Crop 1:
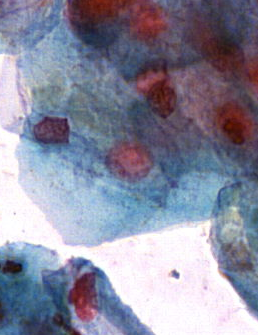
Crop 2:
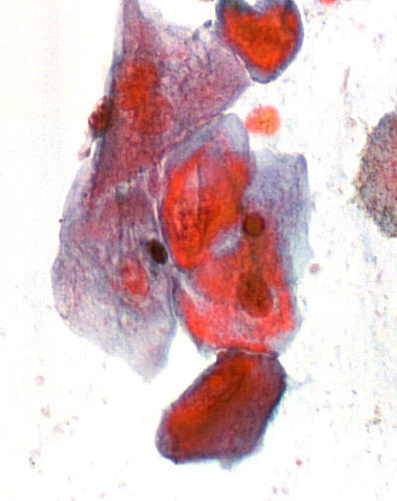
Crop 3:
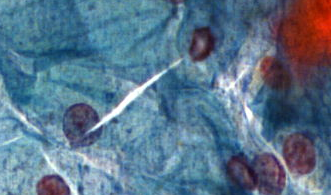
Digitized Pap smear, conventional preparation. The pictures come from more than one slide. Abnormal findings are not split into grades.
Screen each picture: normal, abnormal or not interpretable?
Crop 1: no epithelial abnormality (NILM)
Crop 2: epithelial cell abnormality
Crop 3: no epithelial abnormality (NILM)